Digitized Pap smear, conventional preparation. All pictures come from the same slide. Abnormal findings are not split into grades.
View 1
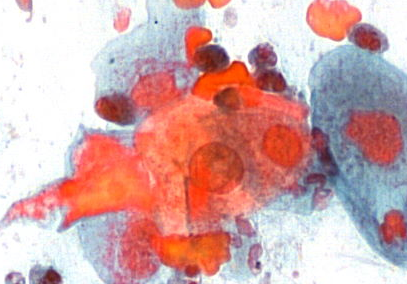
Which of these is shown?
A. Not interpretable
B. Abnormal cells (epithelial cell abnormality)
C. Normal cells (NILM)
B. Abnormal cells (epithelial cell abnormality)
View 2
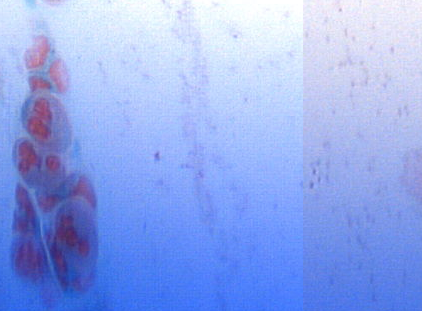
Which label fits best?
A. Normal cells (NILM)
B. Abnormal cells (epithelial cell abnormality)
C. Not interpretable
C. Not interpretable
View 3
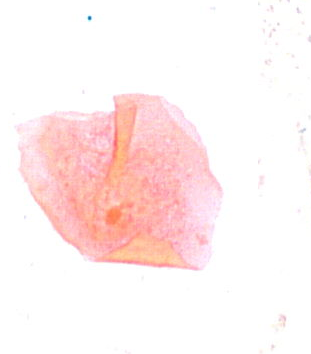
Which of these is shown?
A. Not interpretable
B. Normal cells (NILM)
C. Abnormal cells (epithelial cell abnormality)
A. Not interpretable